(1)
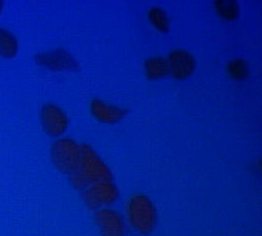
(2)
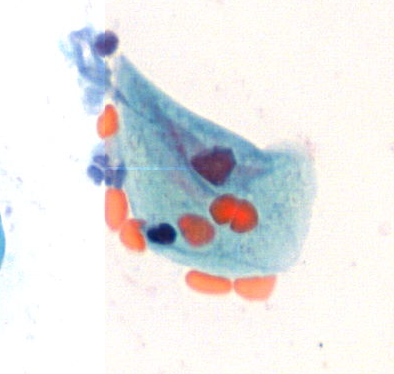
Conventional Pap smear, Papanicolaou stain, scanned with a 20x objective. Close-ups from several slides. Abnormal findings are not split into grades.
Image 1: not interpretable
Image 2: no epithelial abnormality (NILM)